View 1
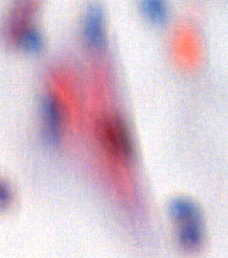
Conventional Pap smear, Papanicolaou stain, scanned with a 20x objective.
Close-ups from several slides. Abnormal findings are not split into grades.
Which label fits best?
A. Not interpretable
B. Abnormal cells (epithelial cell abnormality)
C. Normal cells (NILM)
A. Not interpretable
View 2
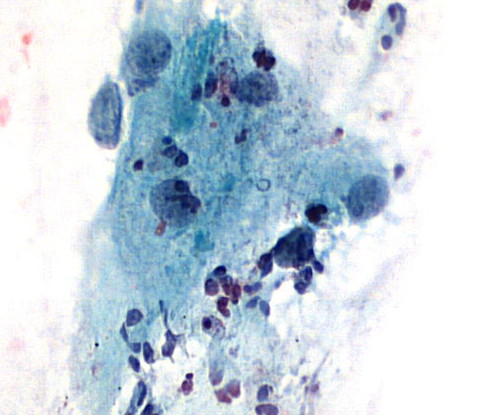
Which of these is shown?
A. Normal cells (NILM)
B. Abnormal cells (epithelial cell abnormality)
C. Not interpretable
C. Not interpretable
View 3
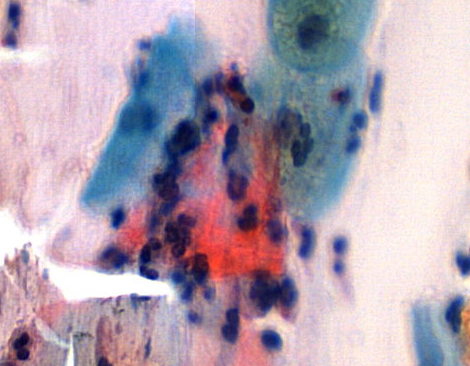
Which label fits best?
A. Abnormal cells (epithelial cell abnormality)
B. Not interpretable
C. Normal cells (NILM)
B. Not interpretable